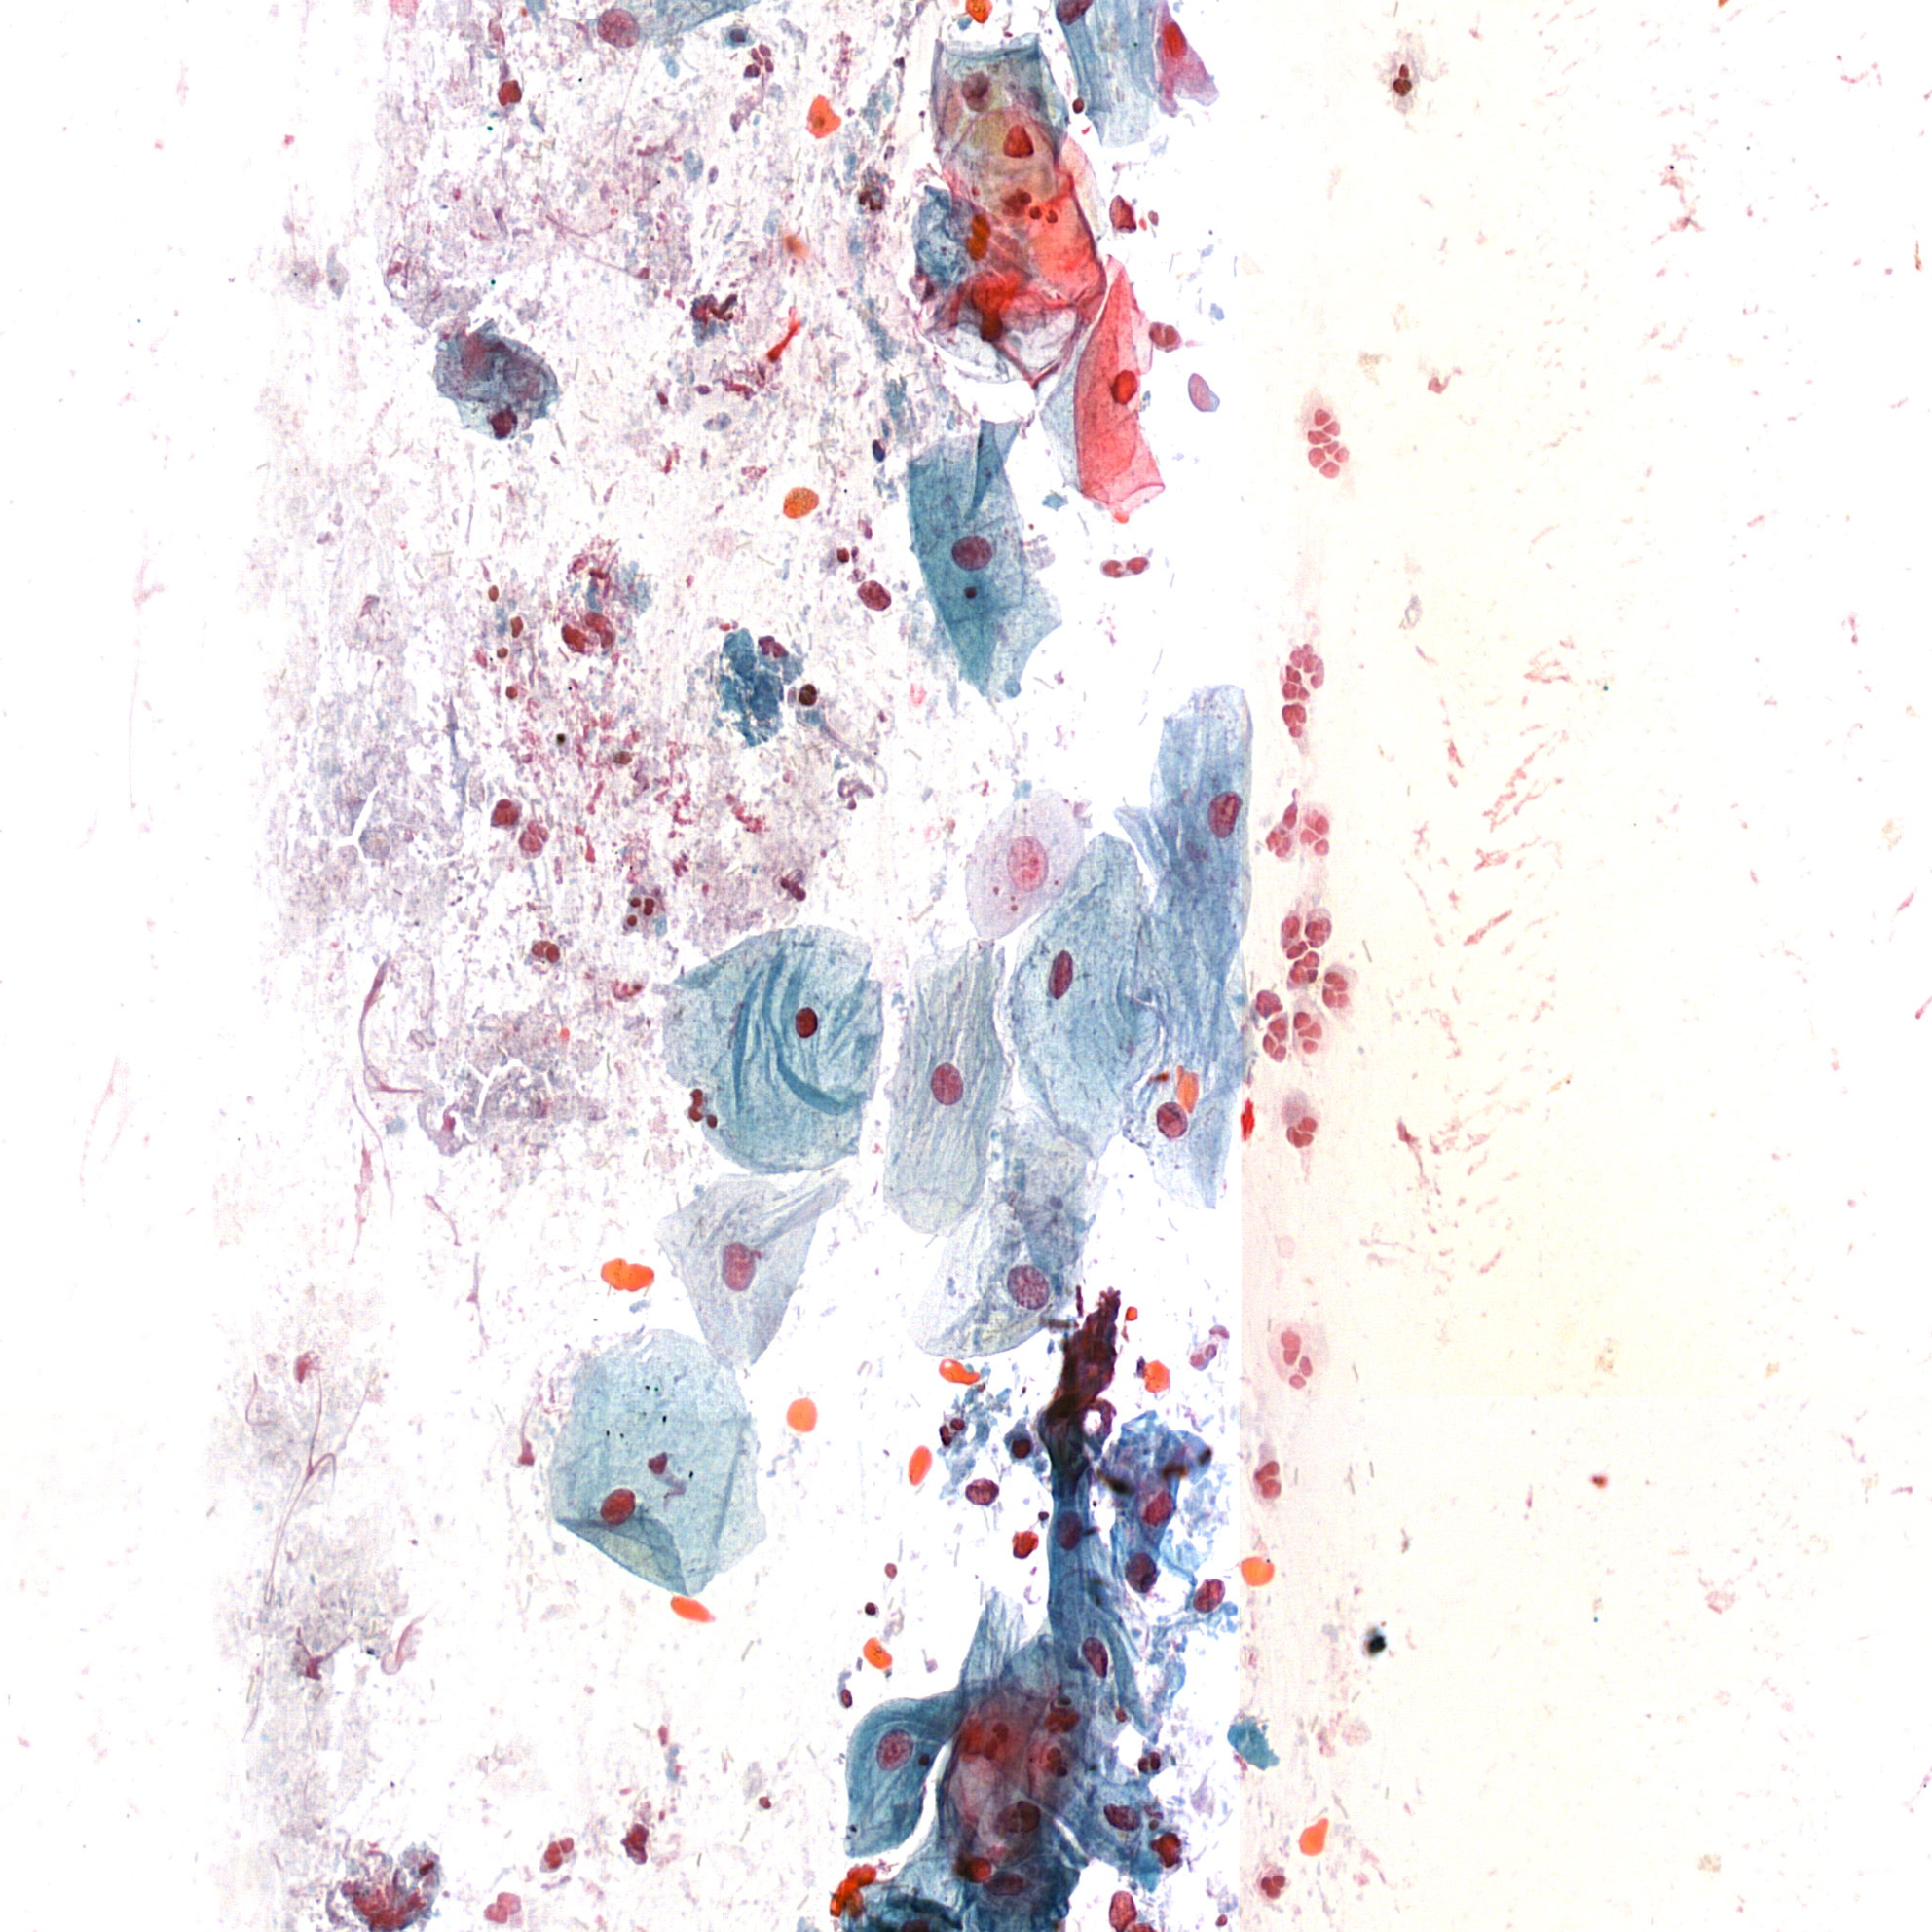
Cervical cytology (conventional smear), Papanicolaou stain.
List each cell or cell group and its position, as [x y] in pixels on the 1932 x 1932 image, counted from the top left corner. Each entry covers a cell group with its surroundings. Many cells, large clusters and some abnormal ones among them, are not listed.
No epithelial abnormality (NILM): [980 560]; [1210 811]; [1083 949]; [1090 1037]; [773 1052]; [654 1468]